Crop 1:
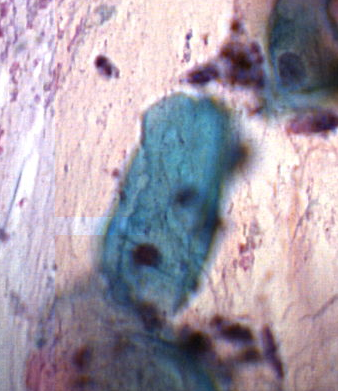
Conventional Pap smear, Papanicolaou stain, scanned with a 20x objective.
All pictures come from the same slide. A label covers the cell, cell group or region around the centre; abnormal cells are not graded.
Screening result: not suitable for evaluation
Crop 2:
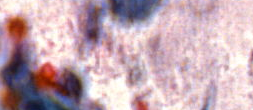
Screening result: not suitable for evaluation
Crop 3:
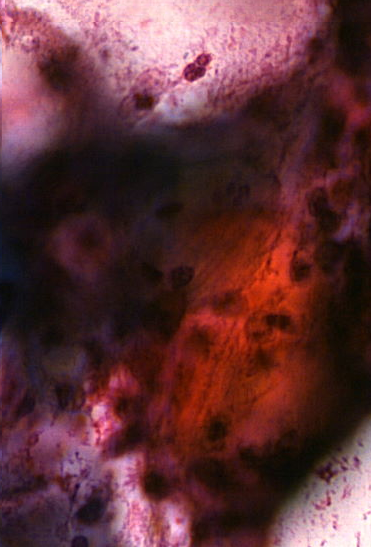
Screening result: not suitable for evaluation